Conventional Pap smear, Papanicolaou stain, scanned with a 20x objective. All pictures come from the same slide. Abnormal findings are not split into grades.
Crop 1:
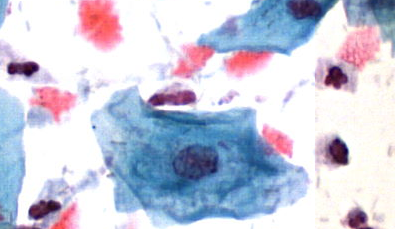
Seen here: no epithelial abnormality (NILM).
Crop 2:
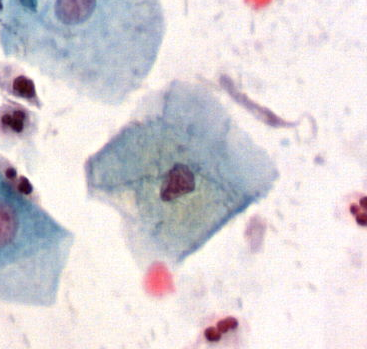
Read as no epithelial abnormality (NILM).
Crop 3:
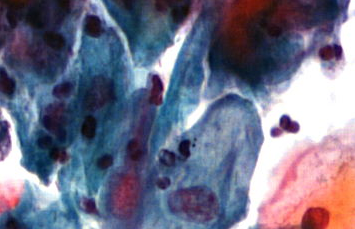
Seen here: abnormal cells (epithelial cell abnormality).
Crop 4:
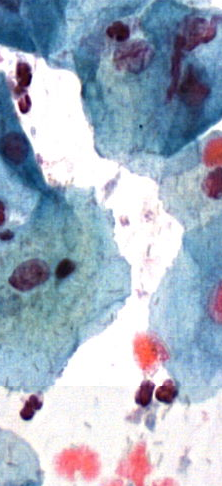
Classified as no epithelial abnormality (NILM).
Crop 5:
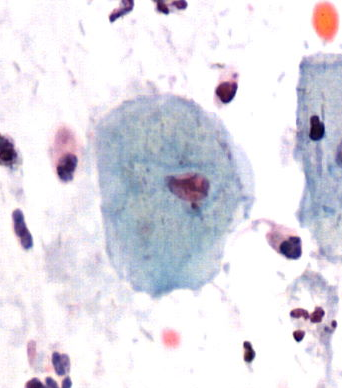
Read as no epithelial abnormality (NILM).
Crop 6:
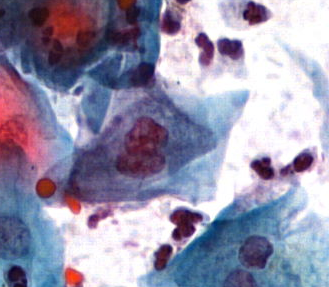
Classified as abnormal cells (epithelial cell abnormality).